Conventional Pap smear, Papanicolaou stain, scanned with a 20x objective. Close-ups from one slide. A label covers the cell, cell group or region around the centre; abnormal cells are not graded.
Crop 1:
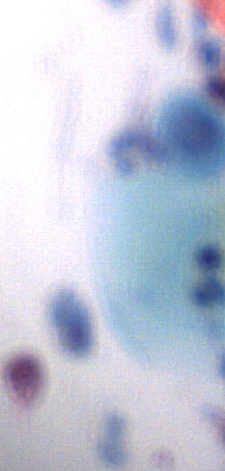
Screening result: unsuitable for assessment
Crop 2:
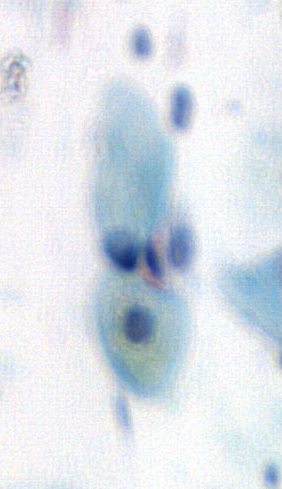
Screening result: unsuitable for assessment
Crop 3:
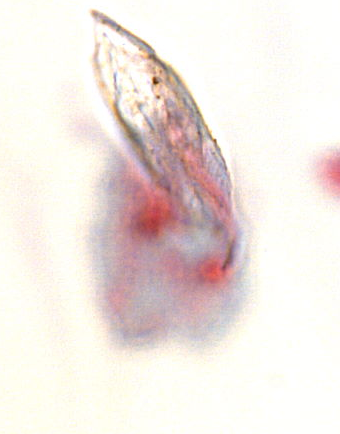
Screening result: unsuitable for assessment
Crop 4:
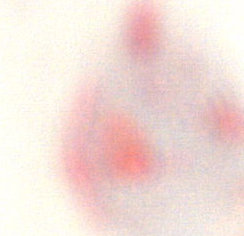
Screening result: unsuitable for assessment